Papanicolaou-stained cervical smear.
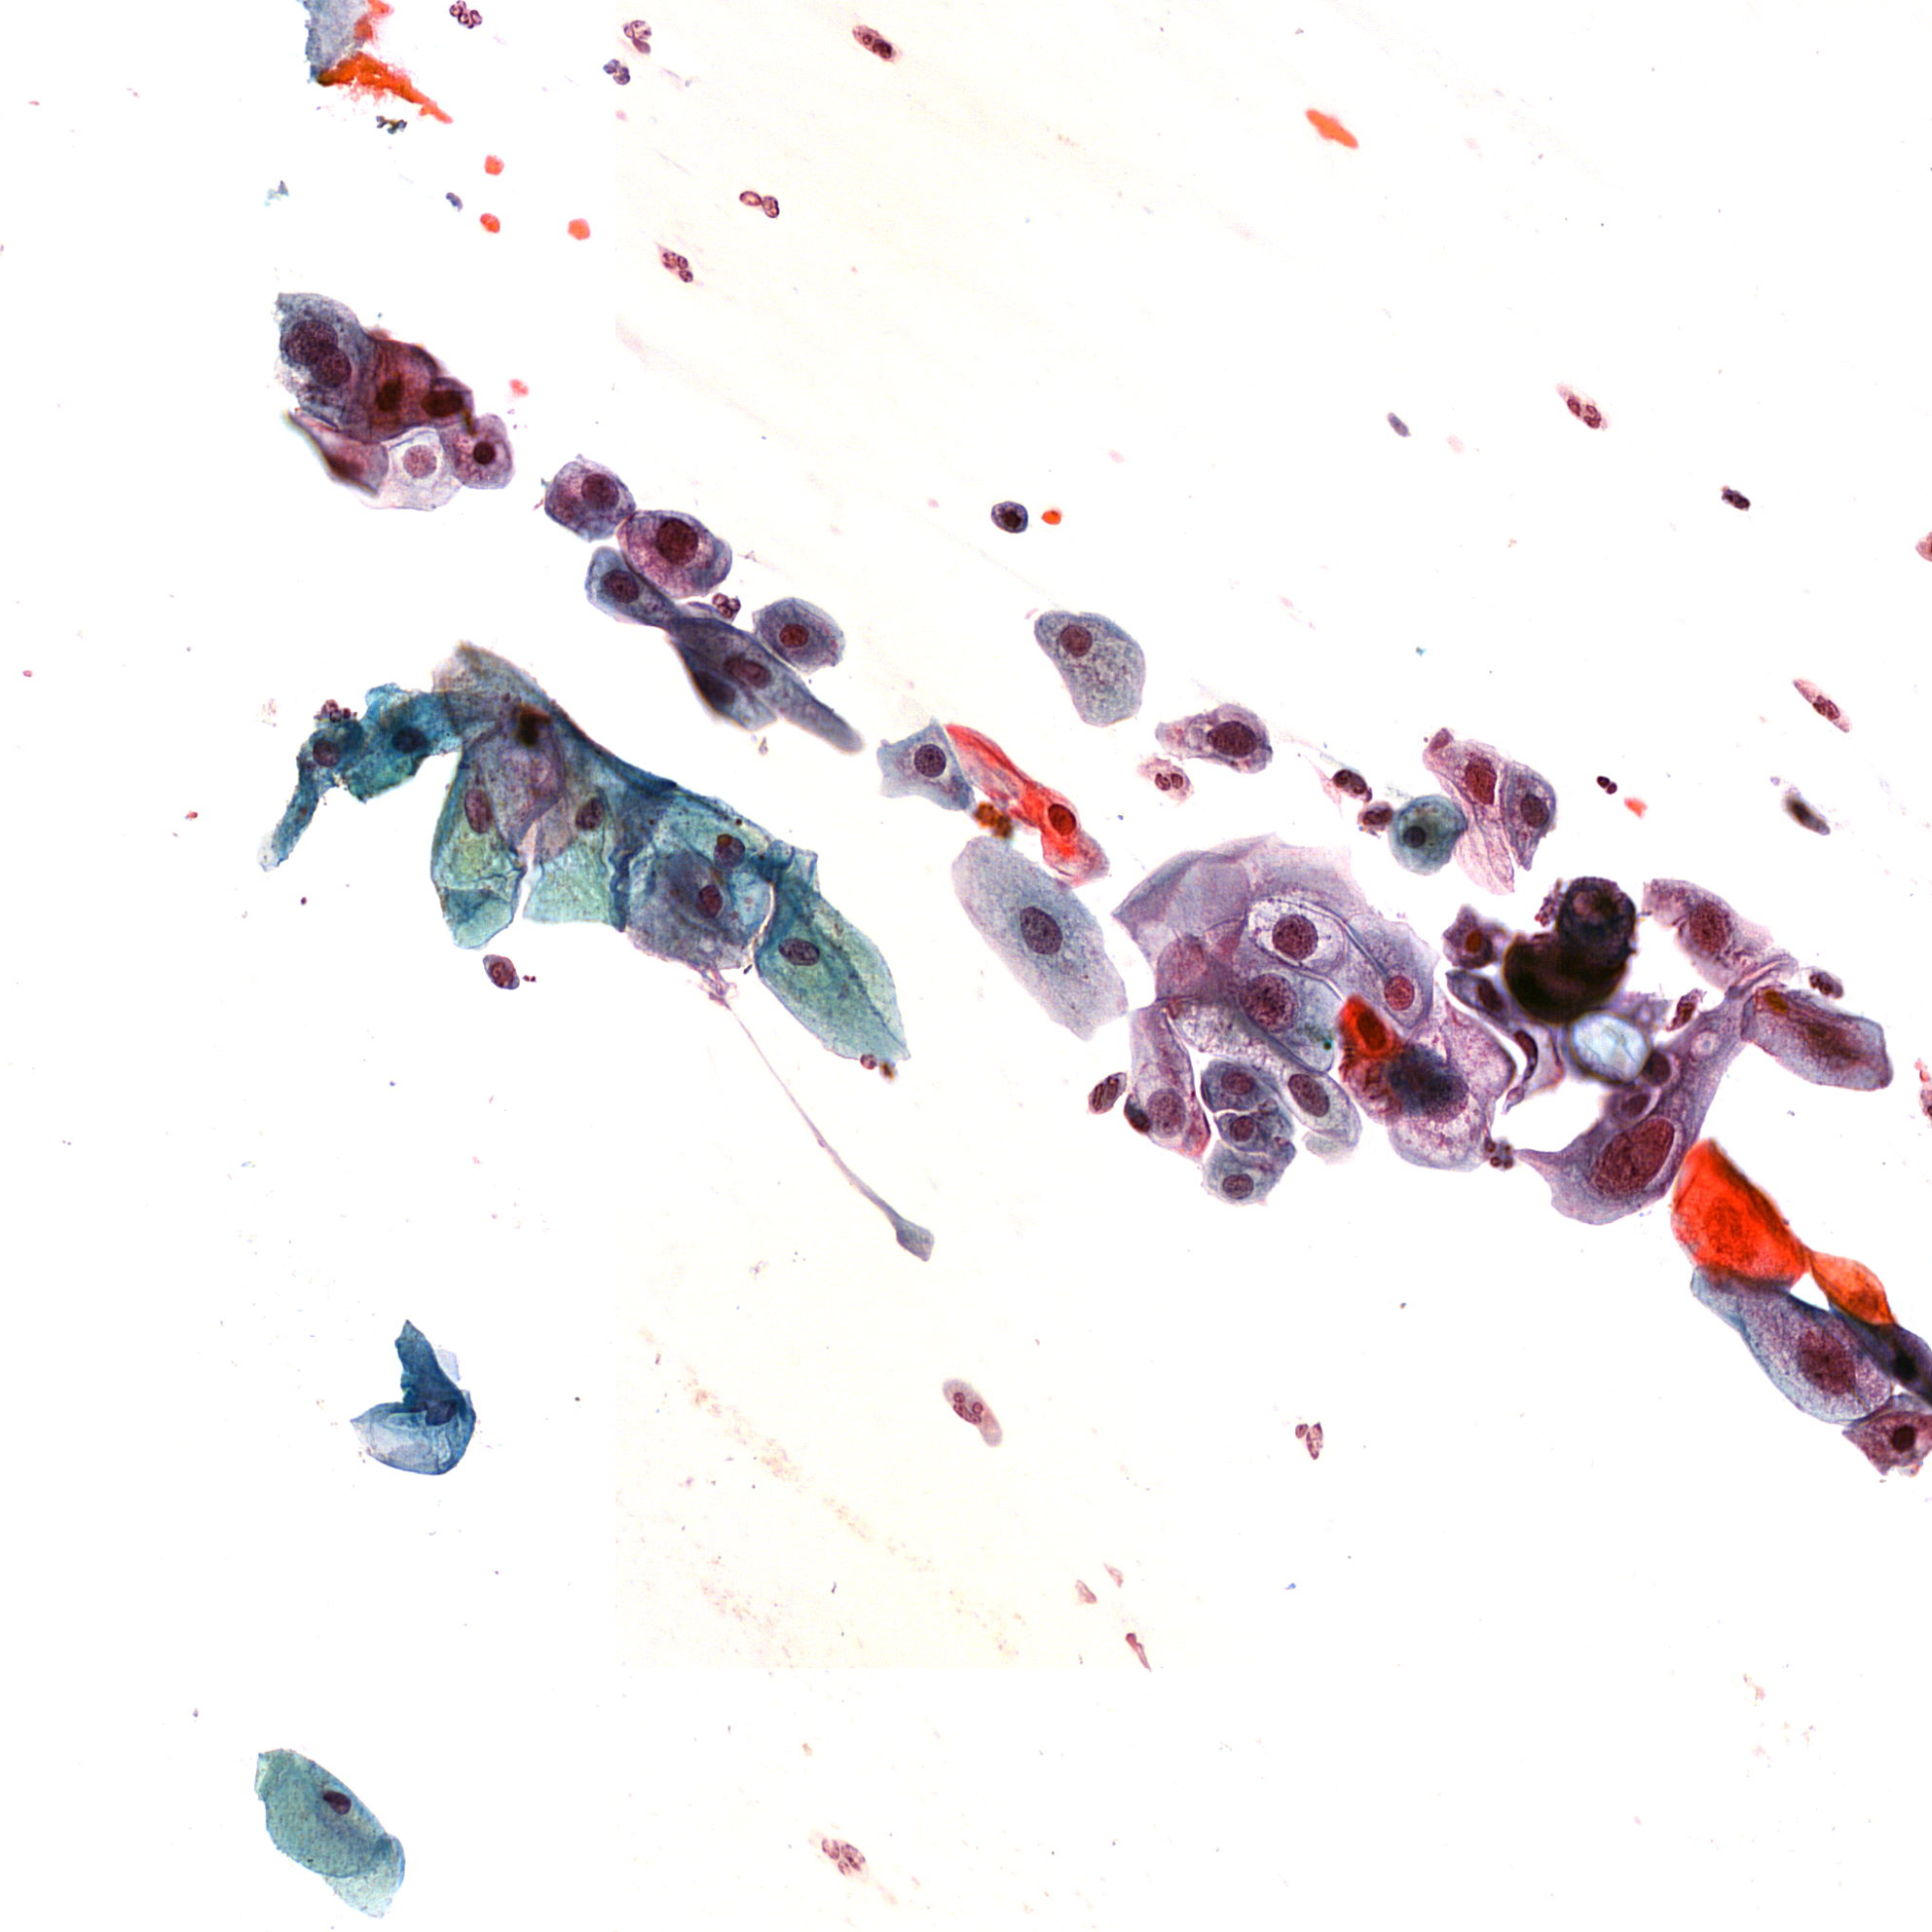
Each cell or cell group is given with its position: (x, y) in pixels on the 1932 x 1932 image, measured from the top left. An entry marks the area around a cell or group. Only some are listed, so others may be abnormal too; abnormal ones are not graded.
Abnormal cells (epithelial cell abnormality) at (402, 415)
Normal, NILM at (1094, 666)
Abnormal cells (epithelial cell abnormality) at (1206, 738)
Abnormal cells (epithelial cell abnormality) at (980, 782)
Abnormal cells (epithelial cell abnormality) at (1040, 933)
Abnormal cells (epithelial cell abnormality) at (1802, 1045)
Abnormal cells (epithelial cell abnormality) at (1424, 1056)
Normal, NILM at (328, 1824)